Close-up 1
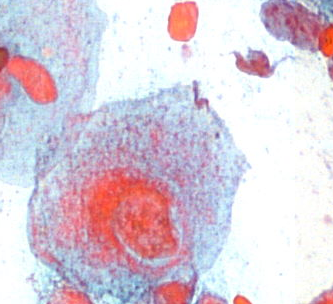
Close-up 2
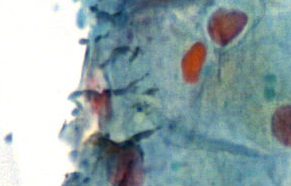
Digitized Pap smear, conventional preparation.
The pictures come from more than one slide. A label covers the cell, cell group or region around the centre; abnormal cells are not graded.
Close-up 1: not interpretable
Close-up 2: no epithelial abnormality (NILM)